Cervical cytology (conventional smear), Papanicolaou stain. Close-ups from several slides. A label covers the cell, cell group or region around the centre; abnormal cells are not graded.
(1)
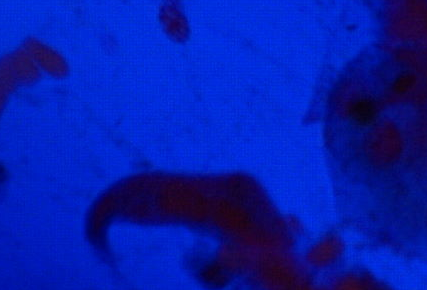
Seen here: unsuitable for assessment.
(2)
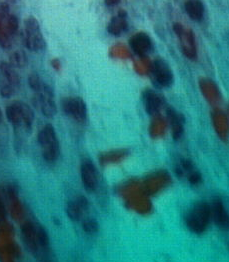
Classified as unsuitable for assessment.
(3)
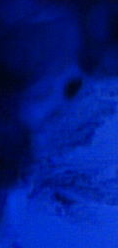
Read as unsuitable for assessment.
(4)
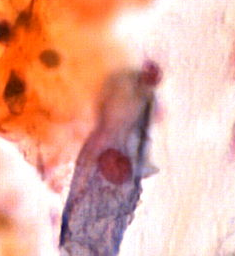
Read as no epithelial abnormality (NILM).
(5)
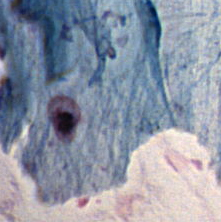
Unsuitable for assessment.